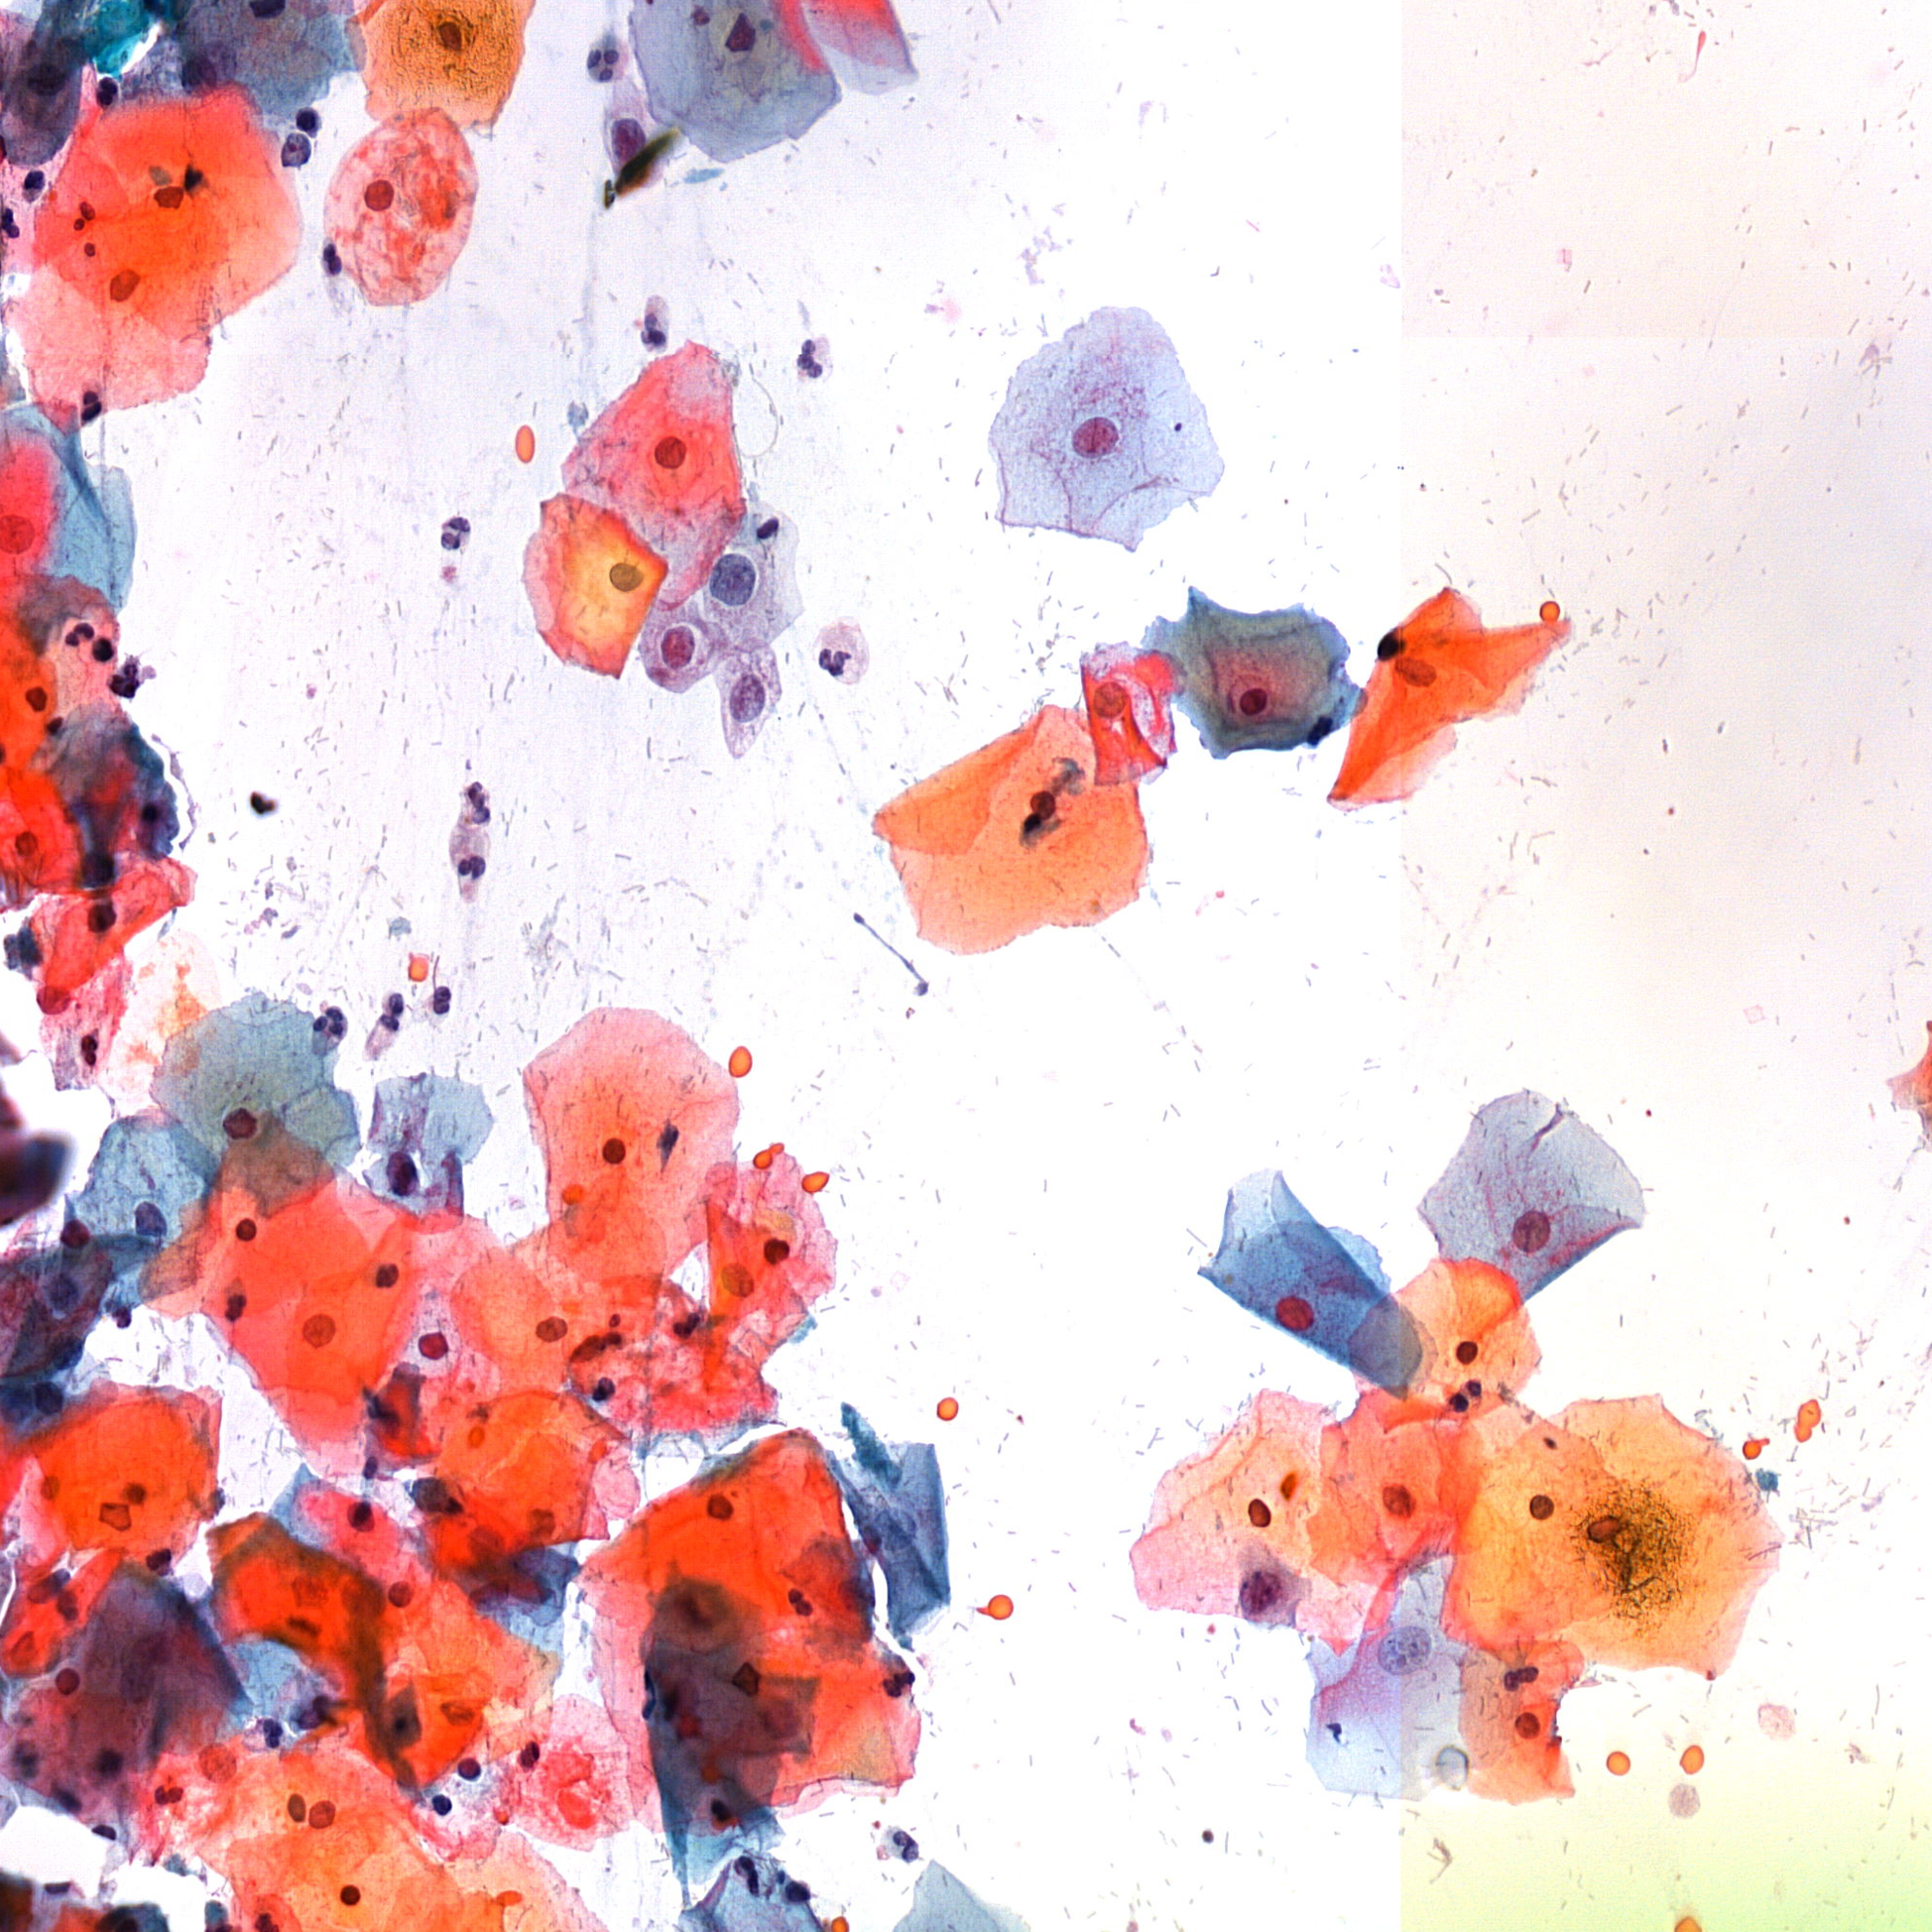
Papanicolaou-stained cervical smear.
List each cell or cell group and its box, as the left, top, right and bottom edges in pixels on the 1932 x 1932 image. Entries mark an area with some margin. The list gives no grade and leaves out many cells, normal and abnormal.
Normal cells (NILM) at left=540, top=0, right=987, bottom=246
Normal cells (NILM) at left=1335, top=1005, right=1733, bottom=1381
Normal cells (NILM) at left=759, top=1357, right=1042, bottom=1708